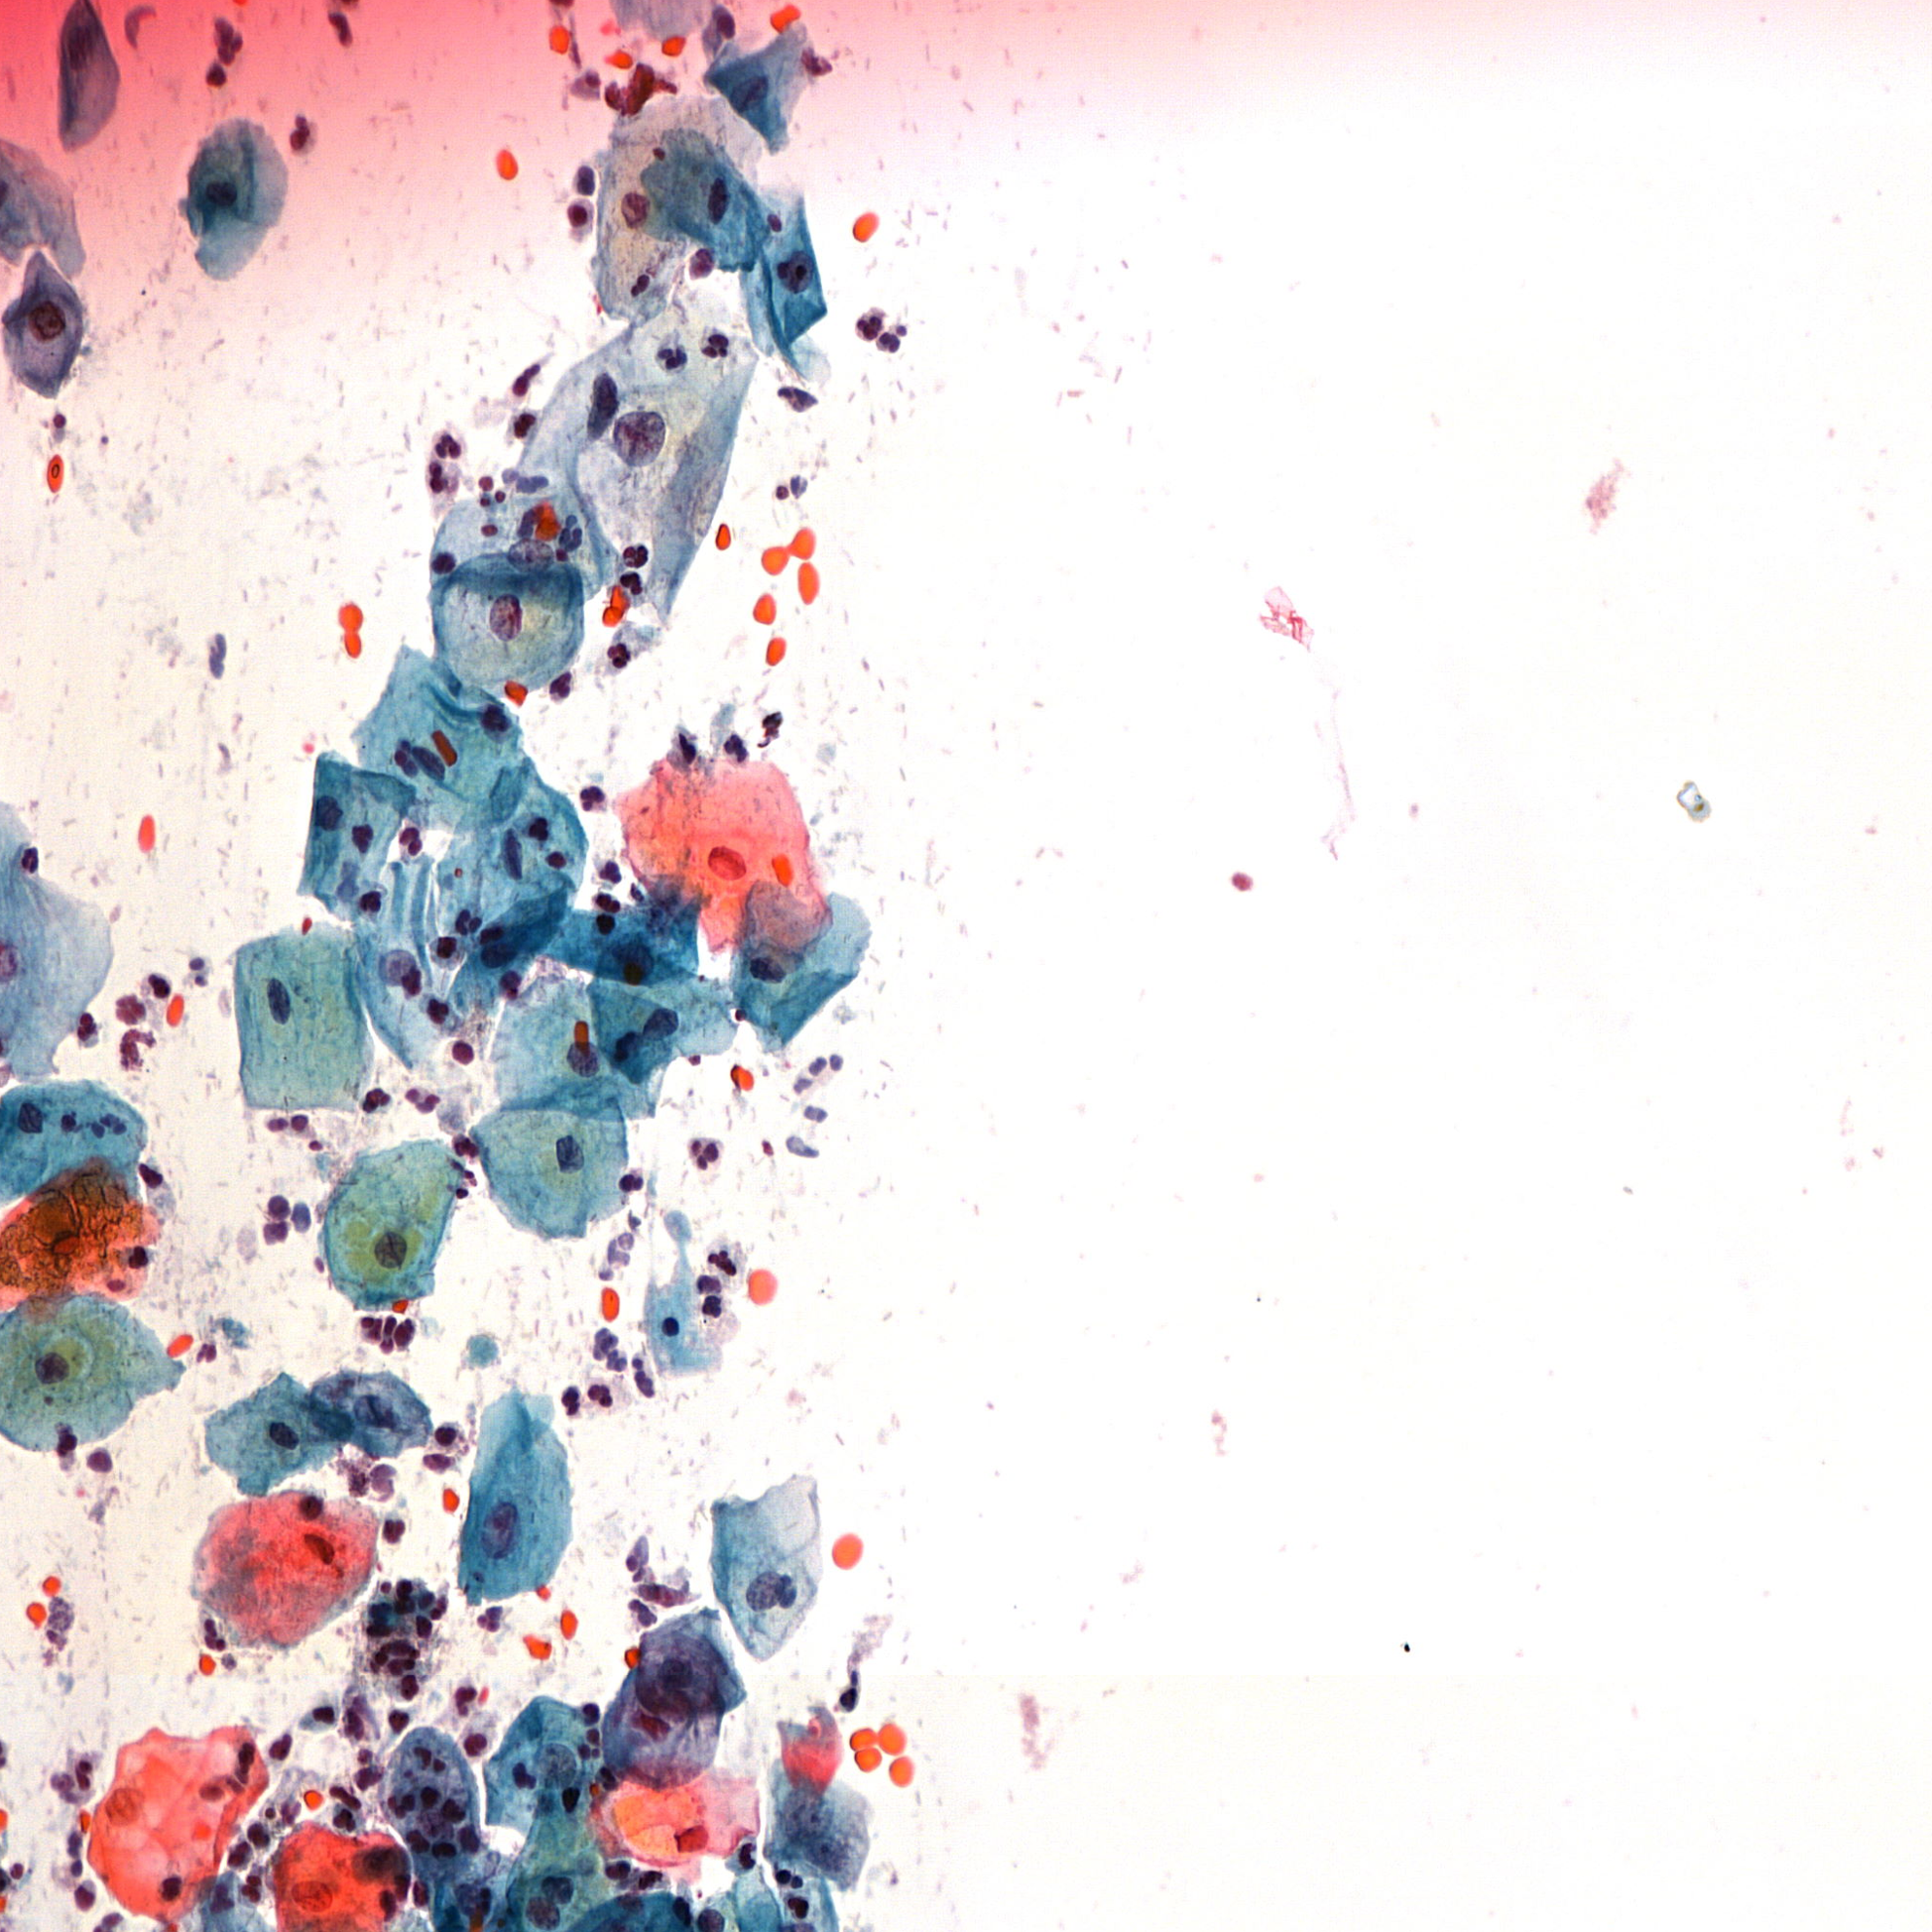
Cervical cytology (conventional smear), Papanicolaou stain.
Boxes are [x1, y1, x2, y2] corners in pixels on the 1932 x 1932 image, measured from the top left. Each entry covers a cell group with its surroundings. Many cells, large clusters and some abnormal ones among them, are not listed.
Epithelial cell abnormality at [567, 363, 804, 671]
Negative for intraepithelial lesion or malignancy (NILM) at [229, 1053, 546, 1405]
Negative for intraepithelial lesion or malignancy (NILM) at [620, 1401, 907, 1725]